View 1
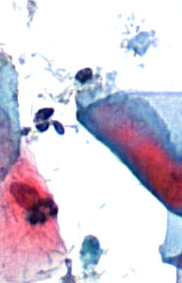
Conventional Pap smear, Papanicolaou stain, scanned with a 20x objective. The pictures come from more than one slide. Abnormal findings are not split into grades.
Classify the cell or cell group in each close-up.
Read as not suitable for evaluation.
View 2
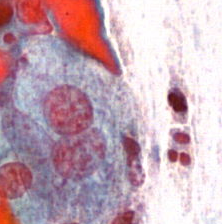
Read as epithelial cell abnormality.
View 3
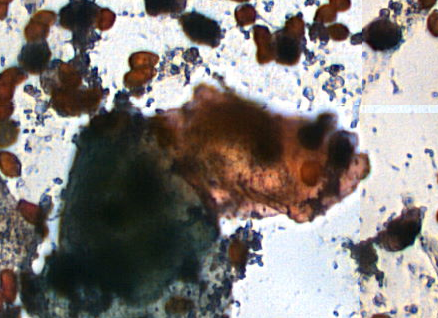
Not suitable for evaluation.
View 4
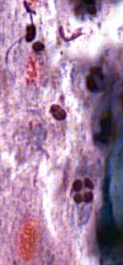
Not suitable for evaluation.